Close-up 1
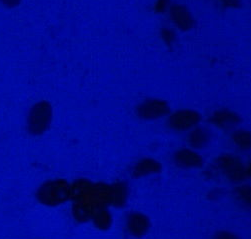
Conventional Pap smear, Papanicolaou stain, scanned with a 20x objective.
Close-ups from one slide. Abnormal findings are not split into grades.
{"screening_result": "not interpretable"}
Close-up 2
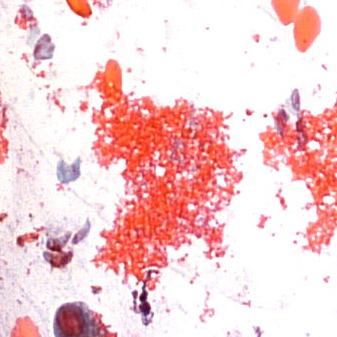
{"screening_result": "not interpretable"}
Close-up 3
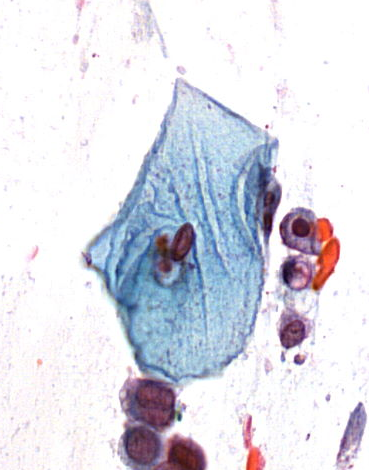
{"screening_result": "normal cells (NILM)"}